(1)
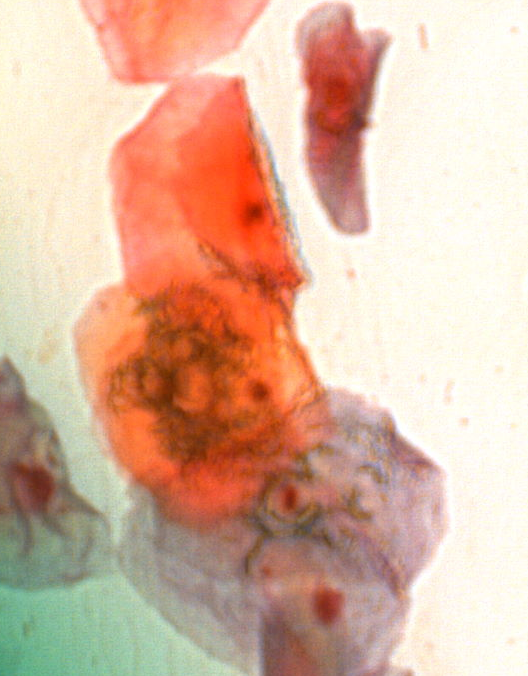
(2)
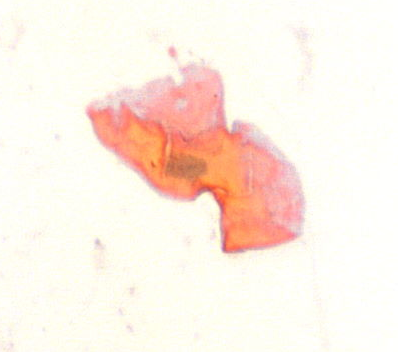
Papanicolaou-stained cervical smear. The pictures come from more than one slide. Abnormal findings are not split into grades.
Image 1: not suitable for evaluation
Image 2: not suitable for evaluation